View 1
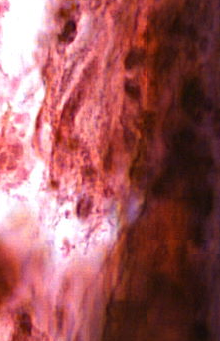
Digitized Pap smear, conventional preparation.
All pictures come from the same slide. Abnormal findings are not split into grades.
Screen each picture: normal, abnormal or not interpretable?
Not suitable for evaluation.
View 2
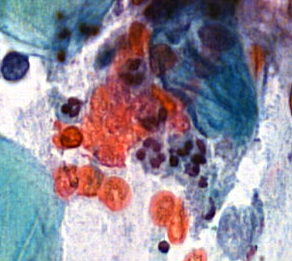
Interpretation: not suitable for evaluation.